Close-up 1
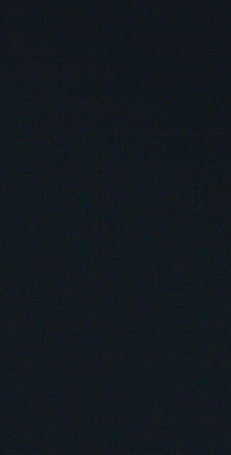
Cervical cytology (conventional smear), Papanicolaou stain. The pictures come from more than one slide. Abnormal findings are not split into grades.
Interpretation: unsuitable for assessment.
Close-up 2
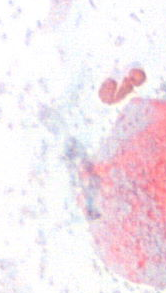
Unsuitable for assessment.